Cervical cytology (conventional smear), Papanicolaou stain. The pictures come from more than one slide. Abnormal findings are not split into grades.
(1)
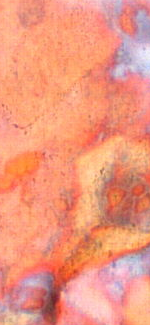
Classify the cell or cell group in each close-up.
Interpretation: not suitable for evaluation.
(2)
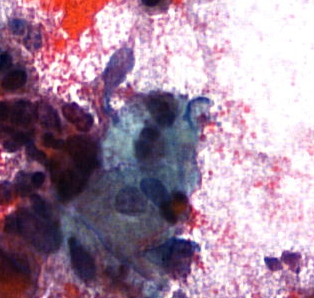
Interpretation: epithelial cell abnormality.
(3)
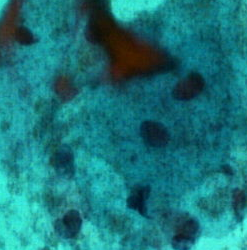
Read as not suitable for evaluation.
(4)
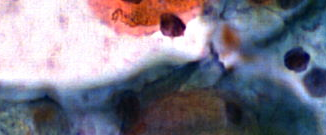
Classified as normal cells (NILM).
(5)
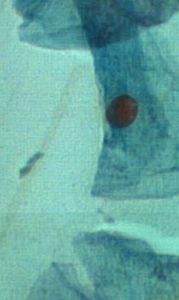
Interpretation: normal cells (NILM).